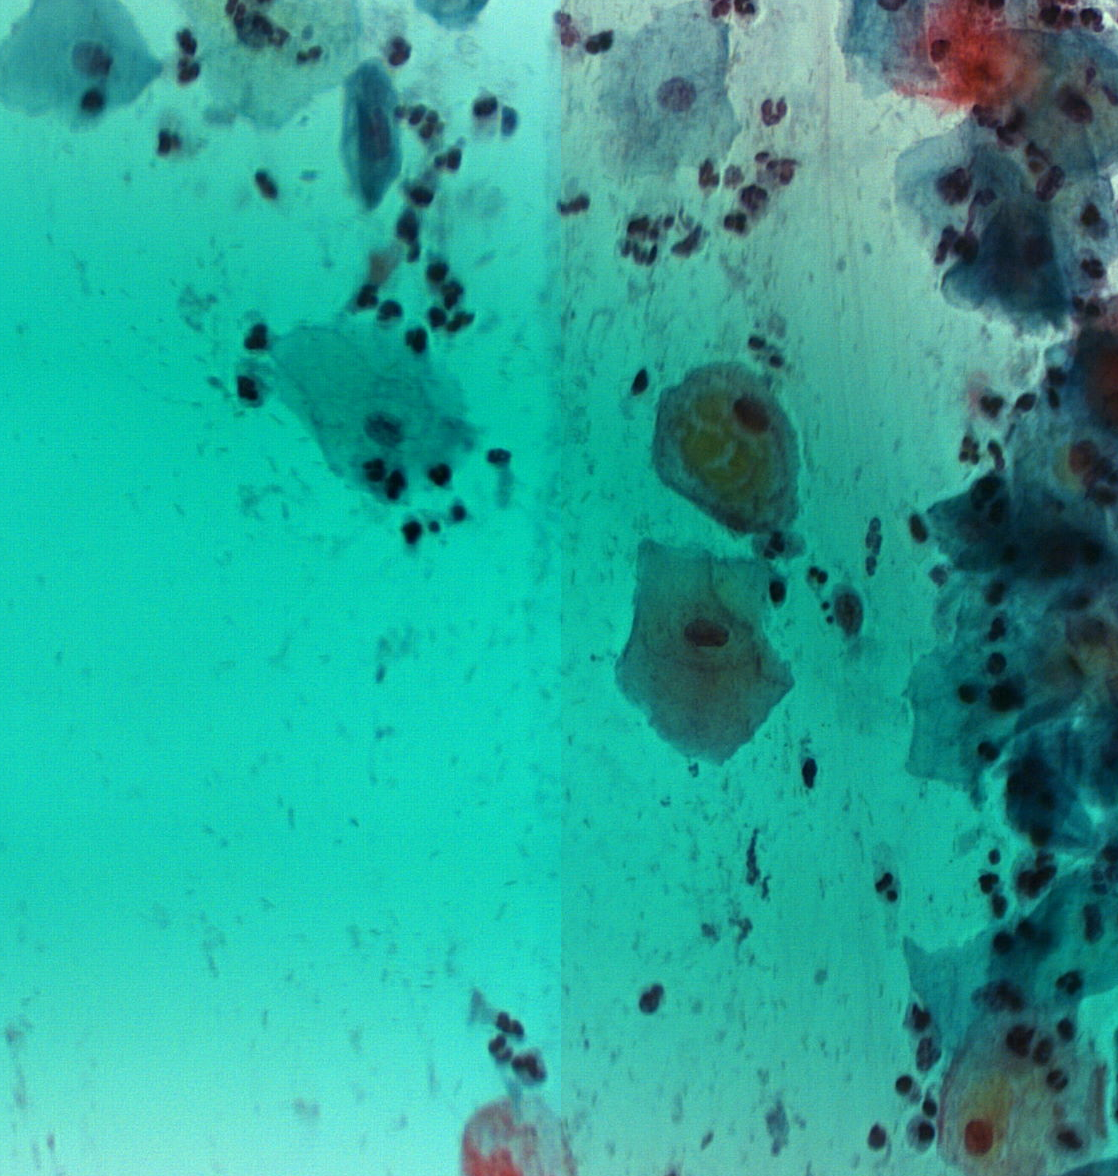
Conventional Pap smear, Papanicolaou stain, scanned with a 20x objective.
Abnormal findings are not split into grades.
Screening result: normal, NILM